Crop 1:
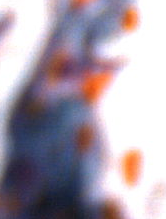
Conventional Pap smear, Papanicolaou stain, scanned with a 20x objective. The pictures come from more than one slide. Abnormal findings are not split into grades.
Classified as unsuitable for assessment.
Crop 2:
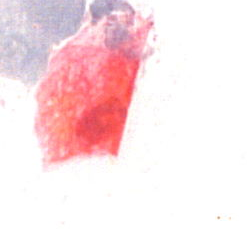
Abnormal cells (epithelial cell abnormality).
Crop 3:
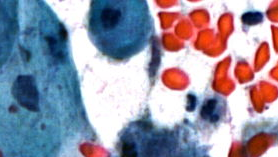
Read as normal, NILM.
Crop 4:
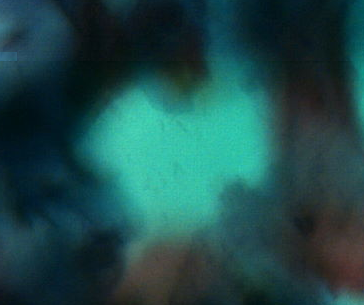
Seen here: unsuitable for assessment.